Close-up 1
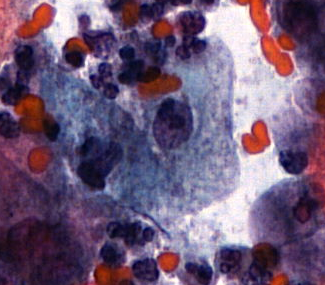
Digitized Pap smear, conventional preparation.
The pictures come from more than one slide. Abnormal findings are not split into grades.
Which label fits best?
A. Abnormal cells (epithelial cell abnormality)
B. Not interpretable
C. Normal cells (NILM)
A. Abnormal cells (epithelial cell abnormality)
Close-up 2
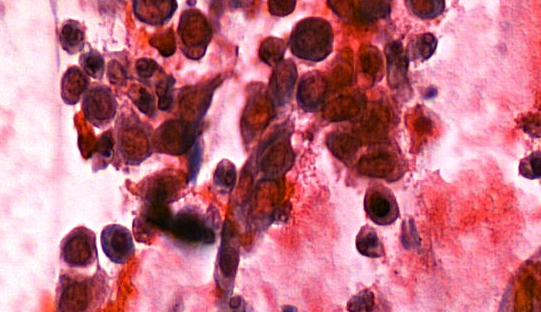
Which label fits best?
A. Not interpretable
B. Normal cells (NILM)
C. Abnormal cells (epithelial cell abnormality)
C. Abnormal cells (epithelial cell abnormality)
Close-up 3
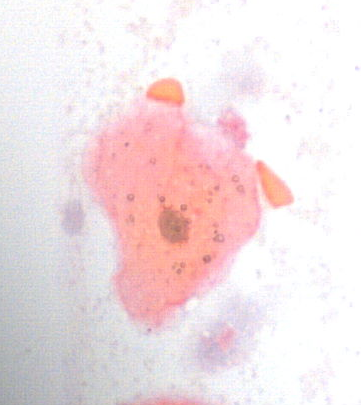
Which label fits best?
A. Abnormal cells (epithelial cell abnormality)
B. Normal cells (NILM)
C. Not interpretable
B. Normal cells (NILM)